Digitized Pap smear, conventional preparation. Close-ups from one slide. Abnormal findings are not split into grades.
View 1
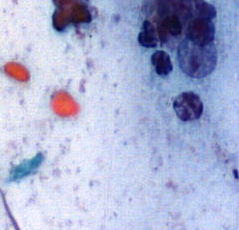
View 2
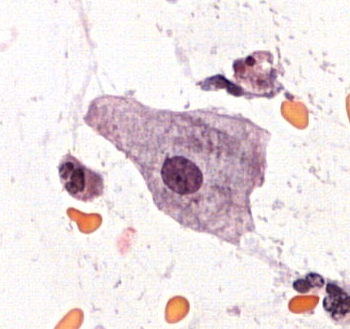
View 1: not suitable for evaluation
View 2: normal cells (NILM)